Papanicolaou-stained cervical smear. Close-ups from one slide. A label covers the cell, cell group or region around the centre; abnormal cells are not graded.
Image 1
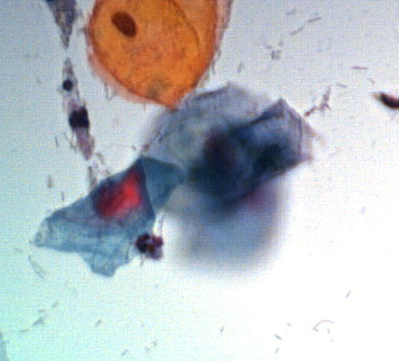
Interpretation: not interpretable.
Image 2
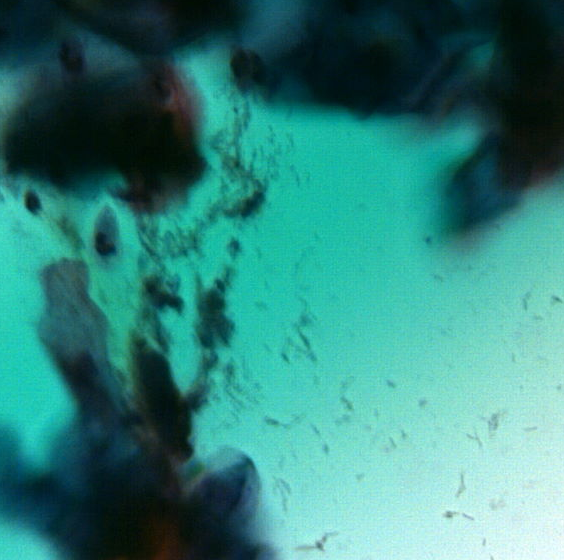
Not interpretable.
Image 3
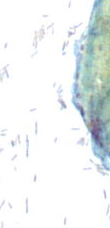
Seen here: not interpretable.
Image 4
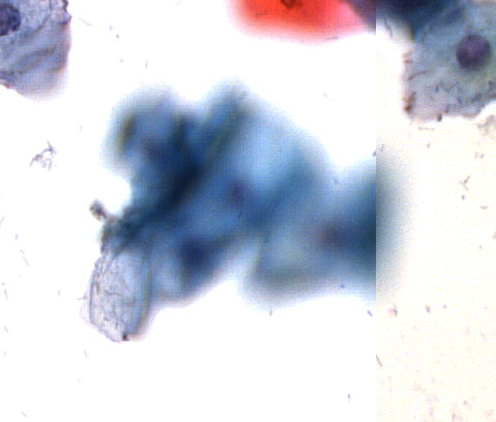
Seen here: not interpretable.
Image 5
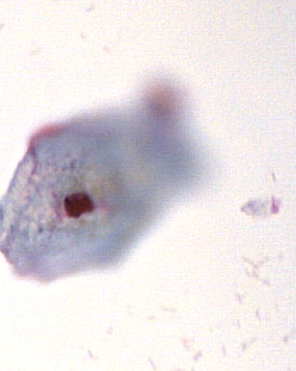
Interpretation: not interpretable.